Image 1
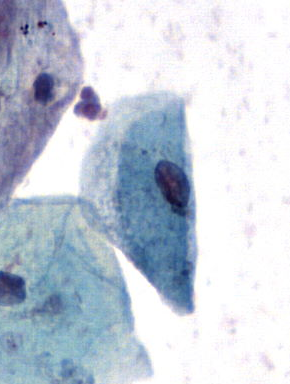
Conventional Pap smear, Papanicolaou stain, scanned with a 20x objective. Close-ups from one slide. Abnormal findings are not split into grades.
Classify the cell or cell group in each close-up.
Interpretation: no epithelial abnormality (NILM).
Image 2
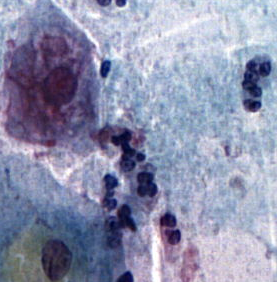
Read as abnormal epithelial cells.
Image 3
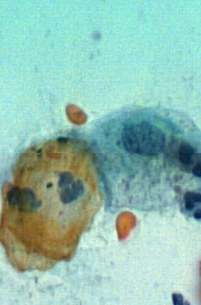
Classified as abnormal epithelial cells.
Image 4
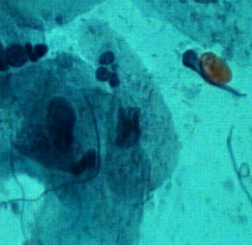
Classified as abnormal epithelial cells.
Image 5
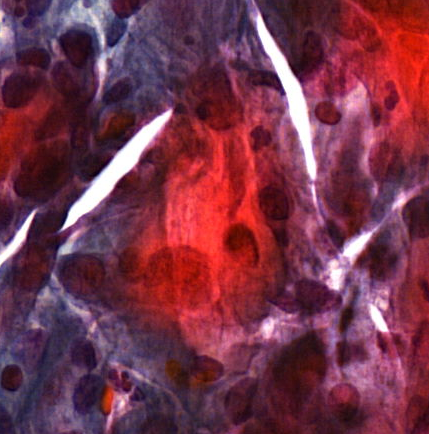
Read as abnormal epithelial cells.